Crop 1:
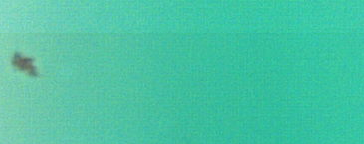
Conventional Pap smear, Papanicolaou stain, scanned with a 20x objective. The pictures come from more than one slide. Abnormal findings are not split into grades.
Interpretation: not interpretable.
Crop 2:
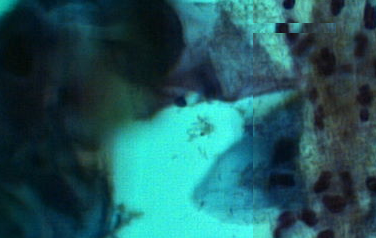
Not interpretable.
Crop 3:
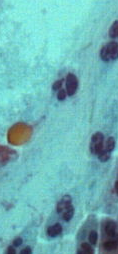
Interpretation: not interpretable.
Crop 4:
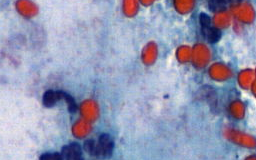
Read as not interpretable.
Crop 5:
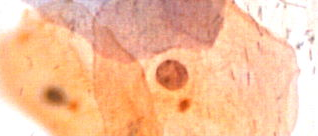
Seen here: negative for intraepithelial lesion or malignancy (NILM).